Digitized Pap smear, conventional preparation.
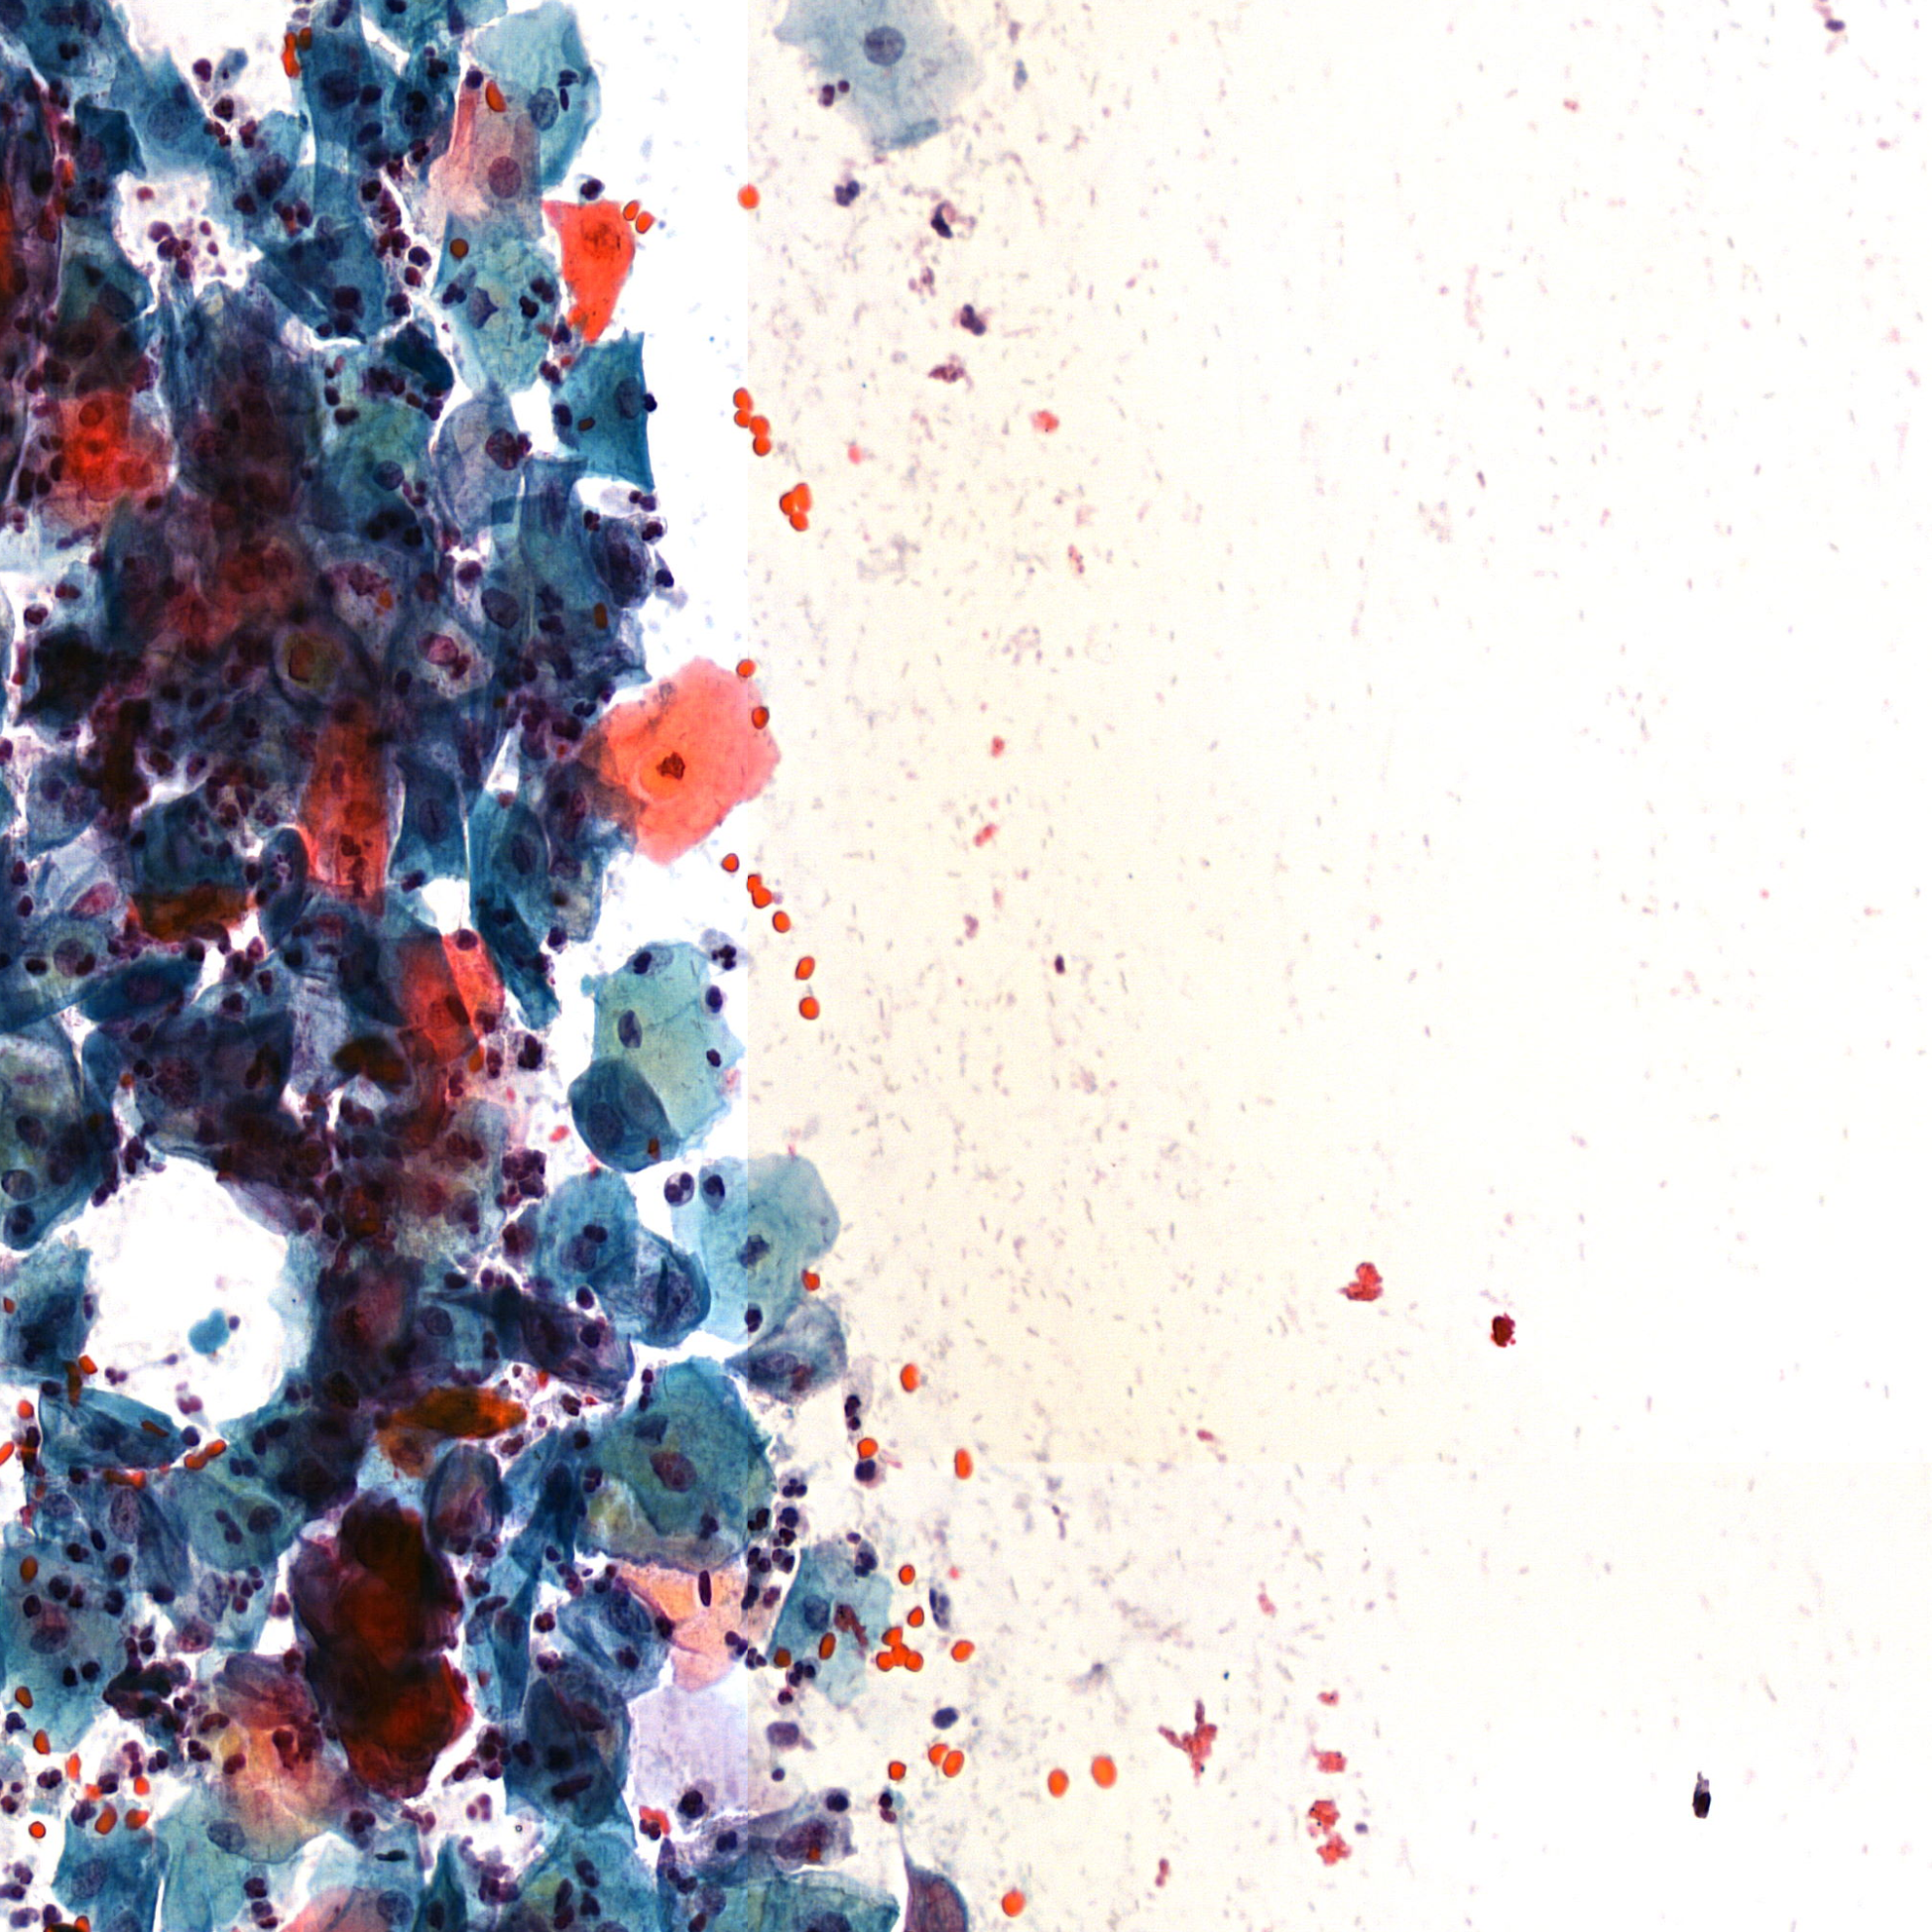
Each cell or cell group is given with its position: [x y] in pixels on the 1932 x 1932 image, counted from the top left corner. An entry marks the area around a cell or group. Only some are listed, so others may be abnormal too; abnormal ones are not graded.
Abnormal cells (epithelial cell abnormality): [439 16]; [207 1843]
Normal, NILM: [877 75]; [543 873]; [835 1616]